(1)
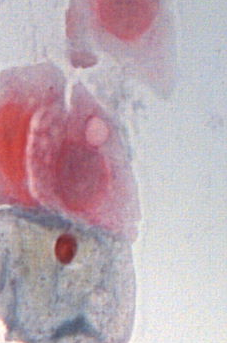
Cervical cytology (conventional smear), Papanicolaou stain.
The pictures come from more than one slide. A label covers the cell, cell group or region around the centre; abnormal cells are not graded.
{"screening_result": "abnormal cells (epithelial cell abnormality)"}
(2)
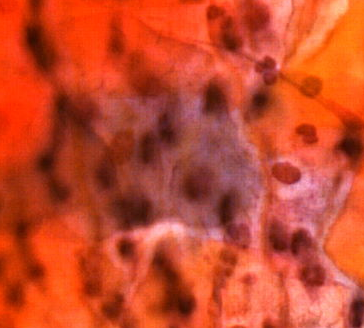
{"screening_result": "not interpretable"}
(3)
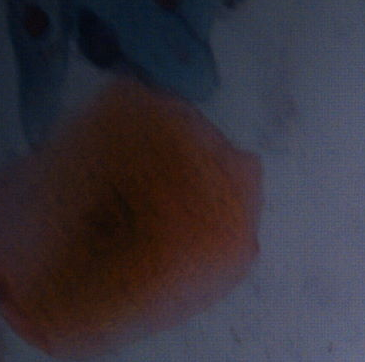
{"screening_result": "not interpretable"}
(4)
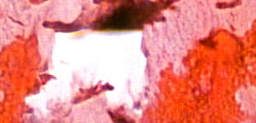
{"screening_result": "not interpretable"}